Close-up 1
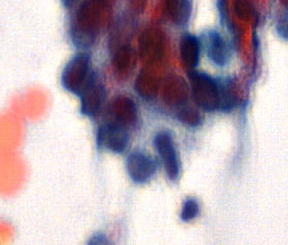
Papanicolaou-stained cervical smear.
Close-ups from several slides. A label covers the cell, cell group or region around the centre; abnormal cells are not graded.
{"screening_result": "abnormal cells (epithelial cell abnormality)"}
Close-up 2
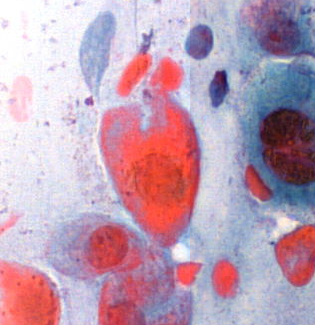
{"screening_result": "normal cells (NILM)"}
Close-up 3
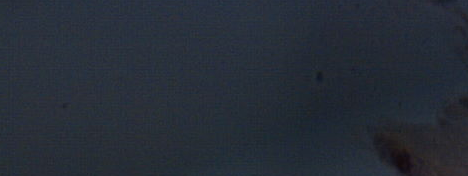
{"screening_result": "not interpretable"}
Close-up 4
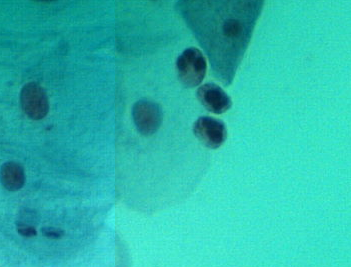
{"screening_result": "normal cells (NILM)"}
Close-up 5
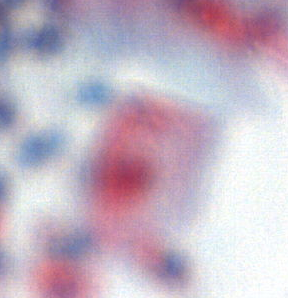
{"screening_result": "not interpretable"}